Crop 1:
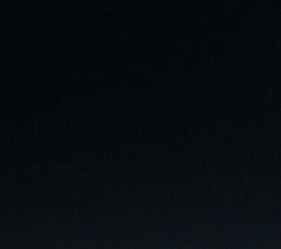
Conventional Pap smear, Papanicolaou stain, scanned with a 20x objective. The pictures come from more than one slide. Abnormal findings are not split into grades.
Interpretation: not suitable for evaluation.
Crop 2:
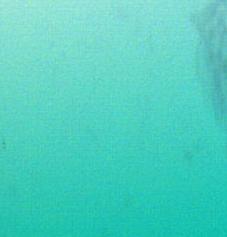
Read as not suitable for evaluation.
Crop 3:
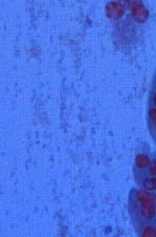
Read as not suitable for evaluation.
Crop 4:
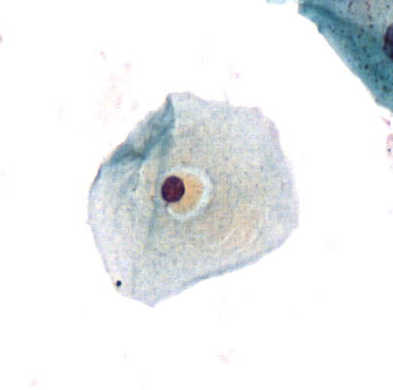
Read as no epithelial abnormality (NILM).
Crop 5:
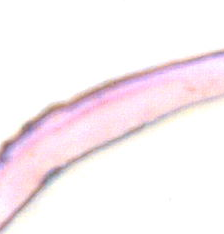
Classified as not suitable for evaluation.
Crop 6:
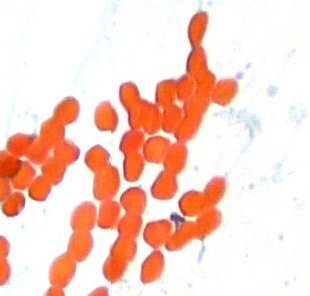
Classified as not suitable for evaluation.